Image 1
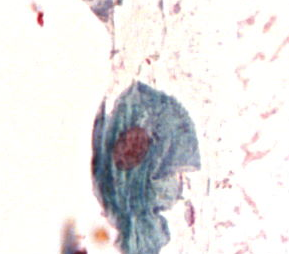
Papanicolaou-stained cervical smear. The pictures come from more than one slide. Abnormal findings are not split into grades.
Classified as normal cells (NILM).
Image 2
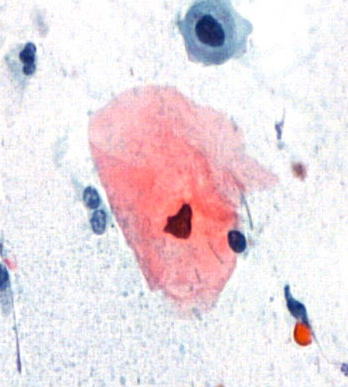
Read as normal cells (NILM).
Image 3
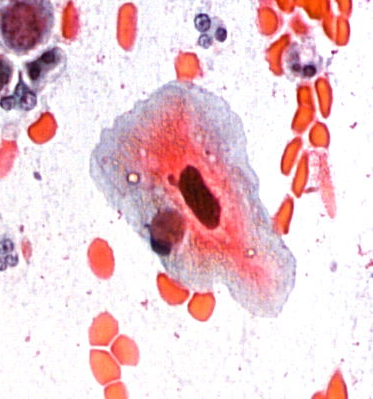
Read as abnormal epithelial cells.